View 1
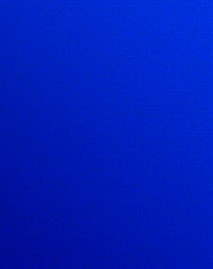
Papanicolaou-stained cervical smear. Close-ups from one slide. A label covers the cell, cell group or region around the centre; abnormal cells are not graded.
Seen here: not suitable for evaluation.
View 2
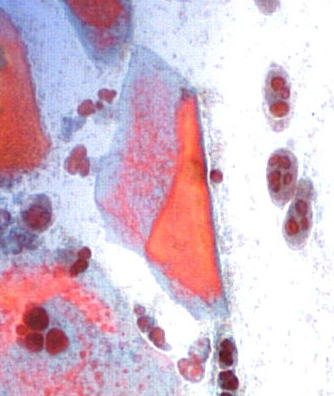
Seen here: not suitable for evaluation.